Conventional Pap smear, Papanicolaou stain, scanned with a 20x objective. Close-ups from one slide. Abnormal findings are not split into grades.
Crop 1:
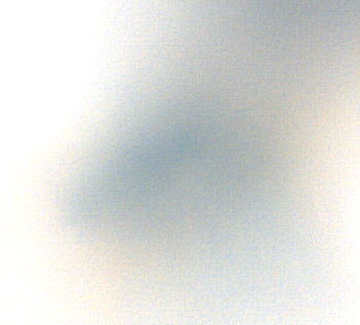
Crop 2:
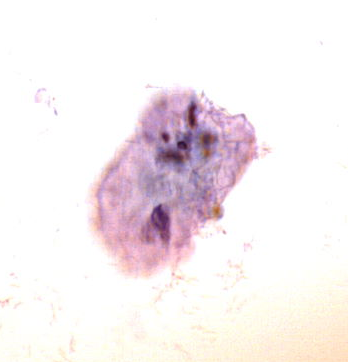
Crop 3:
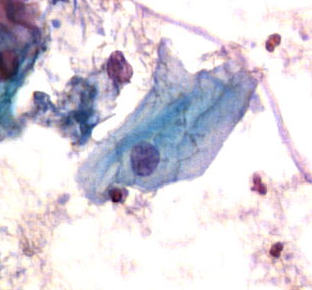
Crop 1: not interpretable
Crop 2: normal cells (NILM)
Crop 3: normal cells (NILM)